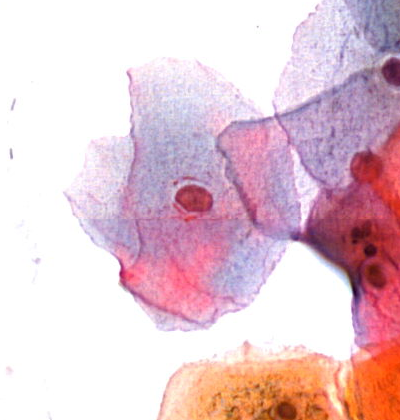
Cervical cytology (conventional smear), Papanicolaou stain.
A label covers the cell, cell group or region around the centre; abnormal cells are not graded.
Screening result: normal, NILM